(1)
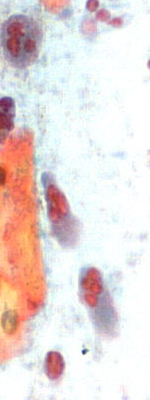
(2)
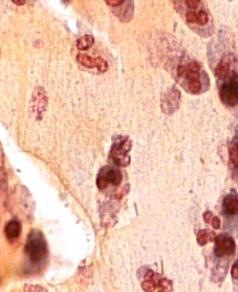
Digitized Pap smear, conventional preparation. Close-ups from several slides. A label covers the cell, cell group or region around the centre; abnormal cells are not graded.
Image 1: not suitable for evaluation
Image 2: no epithelial abnormality (NILM)